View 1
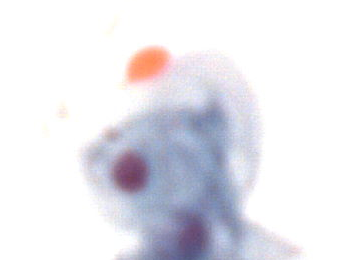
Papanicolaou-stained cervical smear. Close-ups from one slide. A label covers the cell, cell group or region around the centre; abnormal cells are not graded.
Screening result: not interpretable
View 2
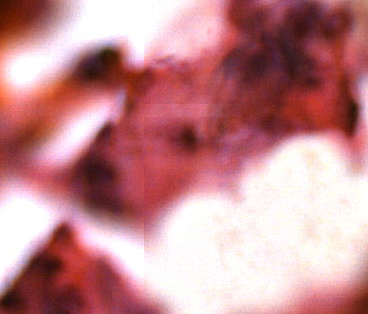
Screening result: not interpretable